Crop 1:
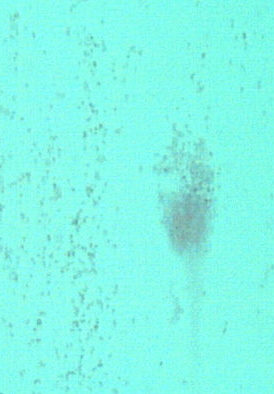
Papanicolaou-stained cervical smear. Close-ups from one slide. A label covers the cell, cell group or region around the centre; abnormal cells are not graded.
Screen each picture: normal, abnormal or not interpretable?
Classified as unsuitable for assessment.
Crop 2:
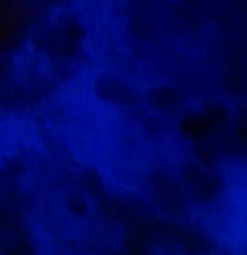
Interpretation: unsuitable for assessment.
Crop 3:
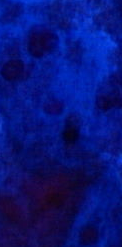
Interpretation: unsuitable for assessment.